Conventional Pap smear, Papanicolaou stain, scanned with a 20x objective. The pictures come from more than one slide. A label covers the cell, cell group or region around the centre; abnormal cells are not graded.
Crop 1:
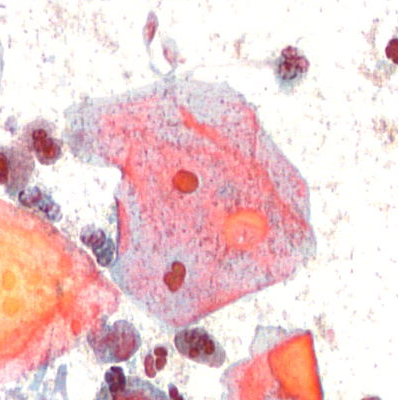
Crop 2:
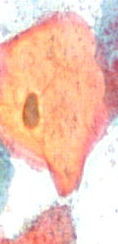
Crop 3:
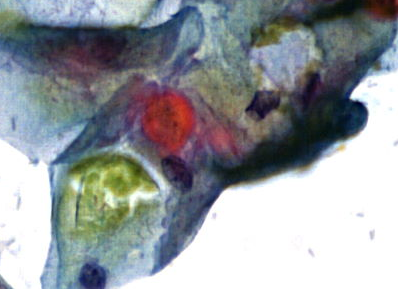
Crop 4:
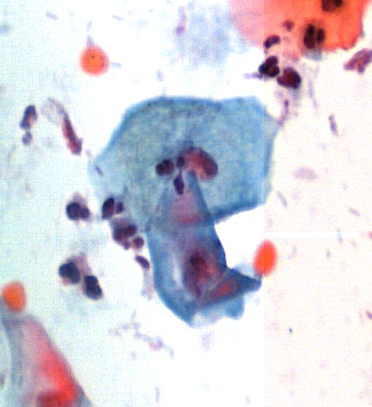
Crop 1: normal cells (NILM)
Crop 2: normal cells (NILM)
Crop 3: not suitable for evaluation
Crop 4: normal cells (NILM)